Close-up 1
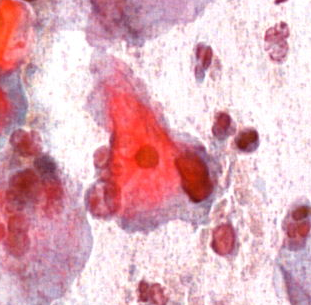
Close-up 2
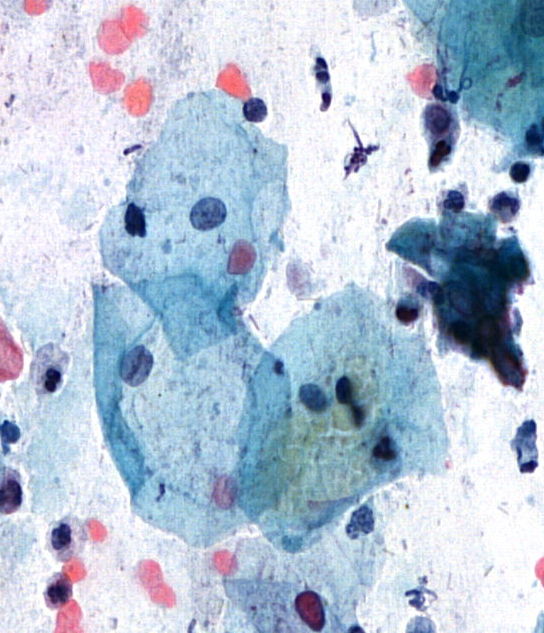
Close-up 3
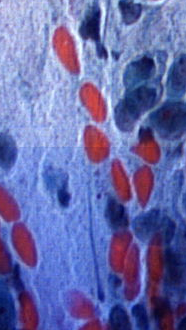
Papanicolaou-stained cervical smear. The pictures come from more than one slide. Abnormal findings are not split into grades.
Close-up 1: negative for intraepithelial lesion or malignancy (NILM)
Close-up 2: negative for intraepithelial lesion or malignancy (NILM)
Close-up 3: unsuitable for assessment